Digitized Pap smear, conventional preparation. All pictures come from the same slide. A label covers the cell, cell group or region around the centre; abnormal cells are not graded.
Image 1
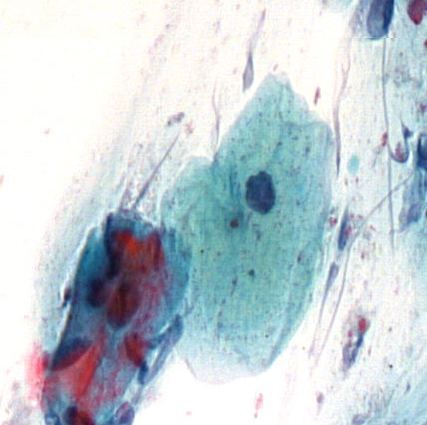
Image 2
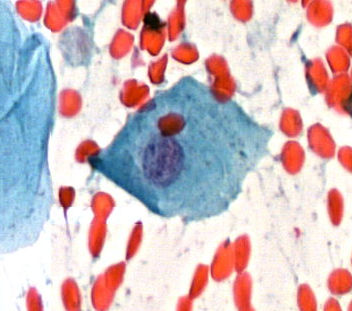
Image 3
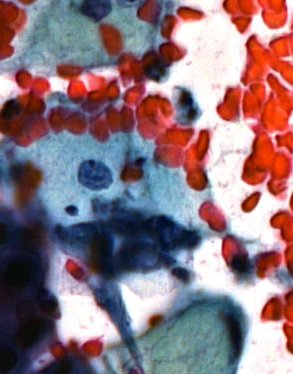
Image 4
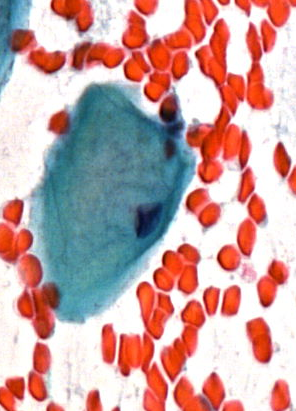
Image 1: normal, NILM
Image 2: normal, NILM
Image 3: normal, NILM
Image 4: normal, NILM